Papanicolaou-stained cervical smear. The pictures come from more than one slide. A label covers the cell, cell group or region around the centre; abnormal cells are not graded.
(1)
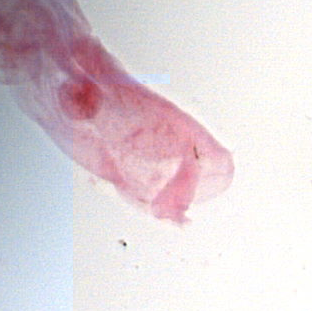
Screening result: normal cells (NILM)
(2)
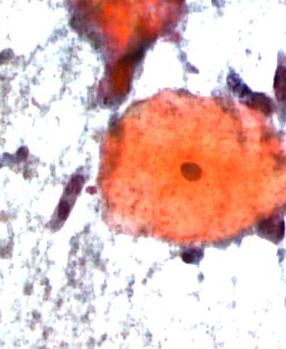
Screening result: normal cells (NILM)
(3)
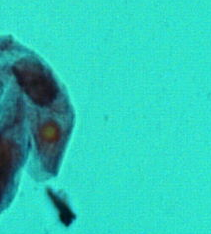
Screening result: unsuitable for assessment
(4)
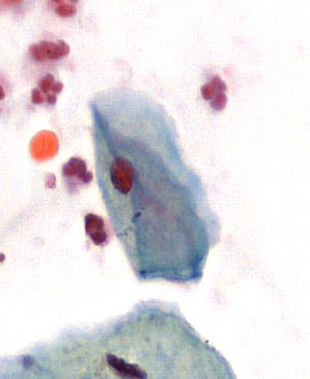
Screening result: normal cells (NILM)
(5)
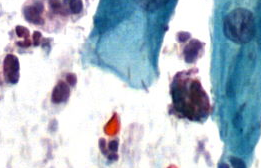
Screening result: abnormal epithelial cells
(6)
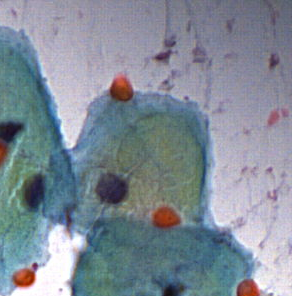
Screening result: normal cells (NILM)